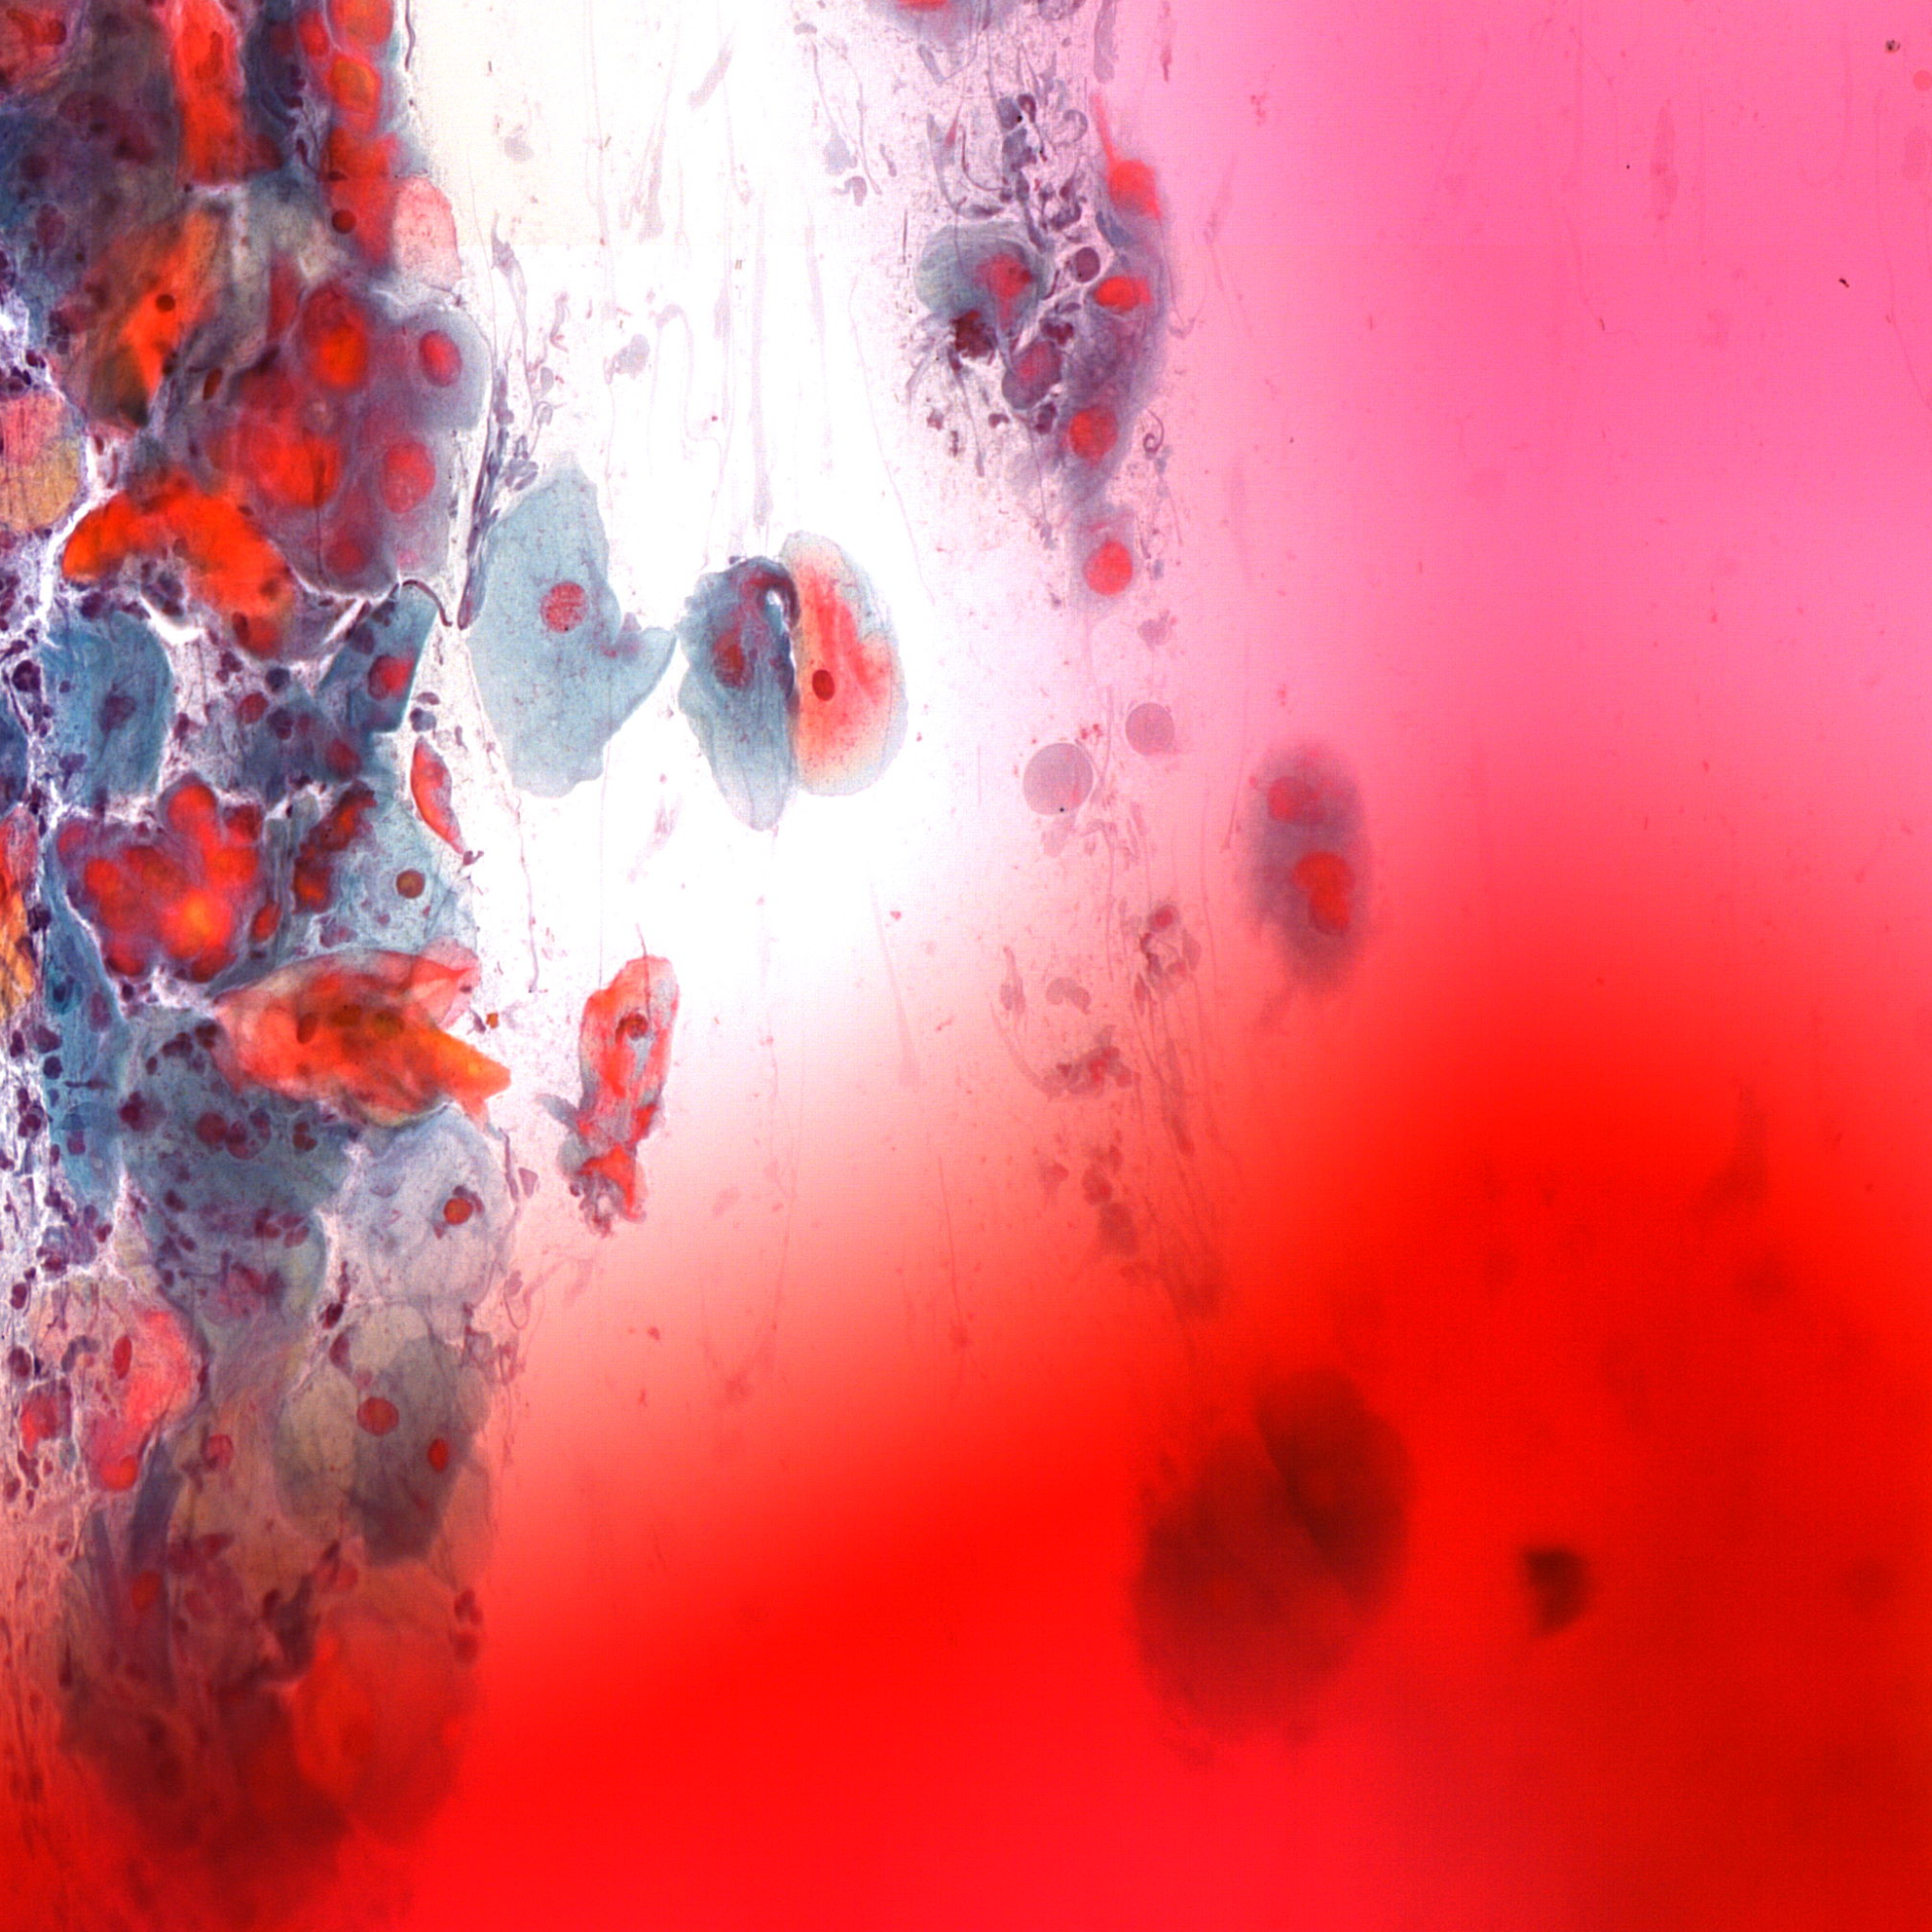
Digitized Pap smear, conventional preparation.
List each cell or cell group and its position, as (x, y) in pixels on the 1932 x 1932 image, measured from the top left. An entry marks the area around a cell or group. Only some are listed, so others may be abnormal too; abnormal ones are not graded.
Normal, NILM at (102, 684)
Normal, NILM at (756, 684)